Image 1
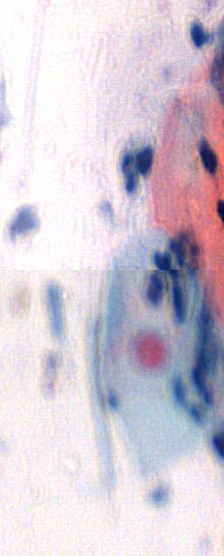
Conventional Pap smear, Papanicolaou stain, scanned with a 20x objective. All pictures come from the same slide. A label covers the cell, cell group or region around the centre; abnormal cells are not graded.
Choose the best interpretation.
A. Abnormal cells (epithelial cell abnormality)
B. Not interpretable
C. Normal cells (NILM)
B. Not interpretable
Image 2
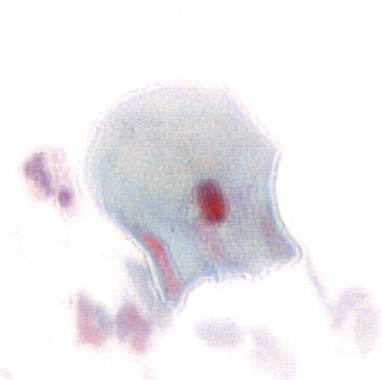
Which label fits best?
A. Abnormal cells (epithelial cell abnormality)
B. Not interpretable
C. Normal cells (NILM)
B. Not interpretable
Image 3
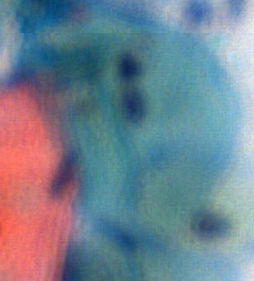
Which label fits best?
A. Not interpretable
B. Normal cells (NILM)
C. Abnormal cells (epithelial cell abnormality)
A. Not interpretable